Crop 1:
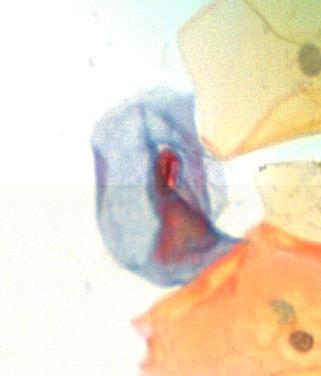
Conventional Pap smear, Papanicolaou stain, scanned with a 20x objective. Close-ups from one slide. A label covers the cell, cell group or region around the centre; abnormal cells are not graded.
Classified as negative for intraepithelial lesion or malignancy (NILM).
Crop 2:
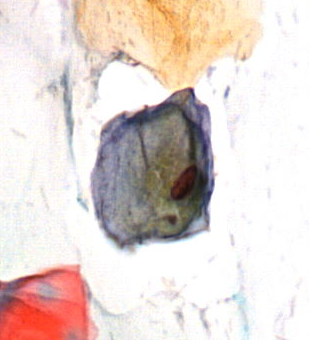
Negative for intraepithelial lesion or malignancy (NILM).